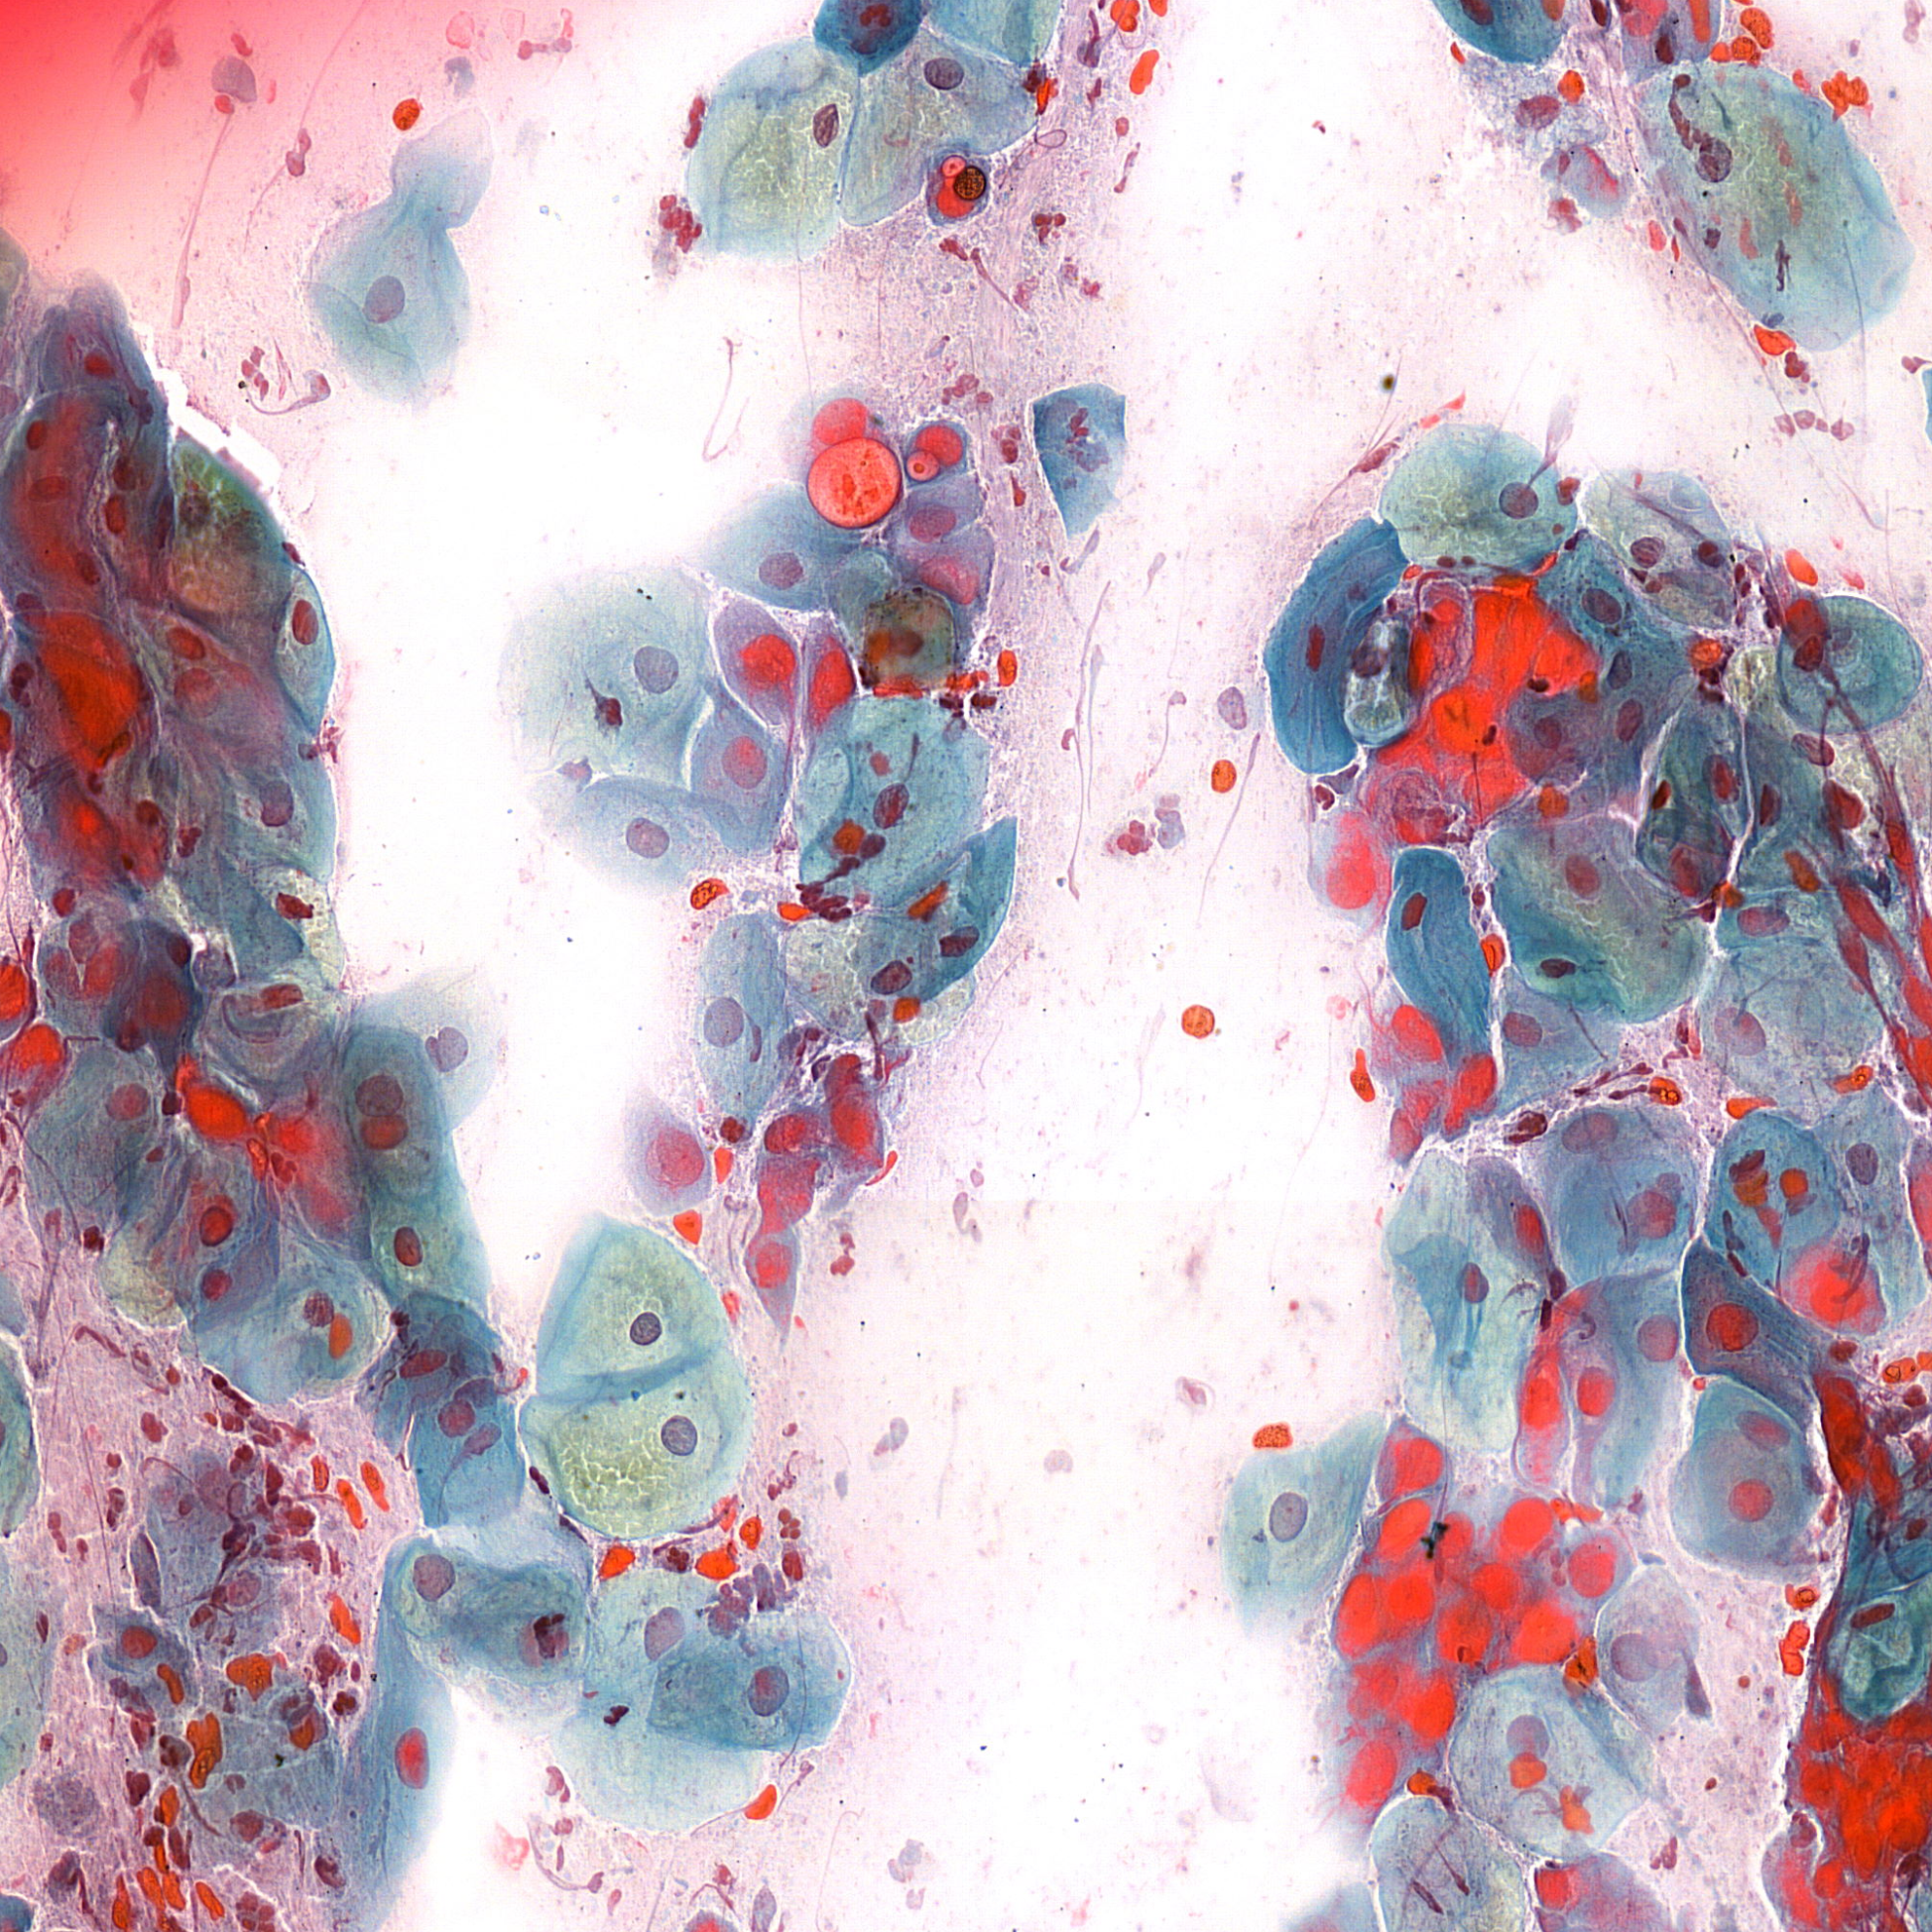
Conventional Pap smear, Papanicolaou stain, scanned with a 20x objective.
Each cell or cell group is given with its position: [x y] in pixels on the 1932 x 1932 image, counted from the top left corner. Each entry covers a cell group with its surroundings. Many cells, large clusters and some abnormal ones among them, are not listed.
Normal, NILM at [885 28]
Abnormal epithelial cells at [780 995]
Abnormal epithelial cells at [1616 1163]
Abnormal epithelial cells at [626 1665]